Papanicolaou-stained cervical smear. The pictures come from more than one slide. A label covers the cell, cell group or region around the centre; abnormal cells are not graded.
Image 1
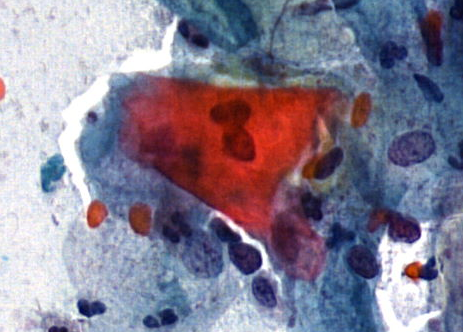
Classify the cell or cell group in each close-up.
Interpretation: abnormal cells (epithelial cell abnormality).
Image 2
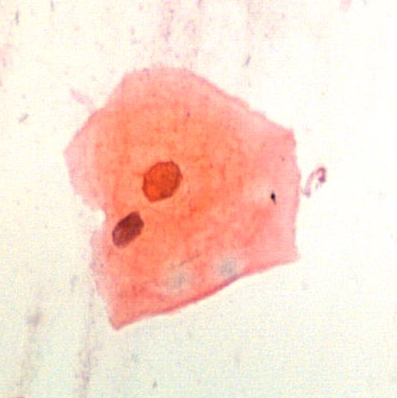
Normal cells (NILM).
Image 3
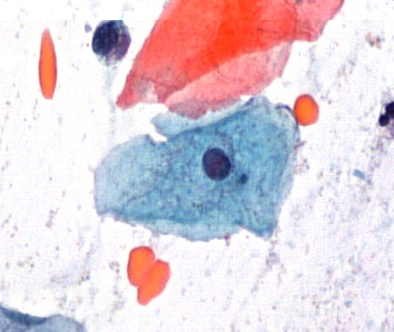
Read as normal cells (NILM).
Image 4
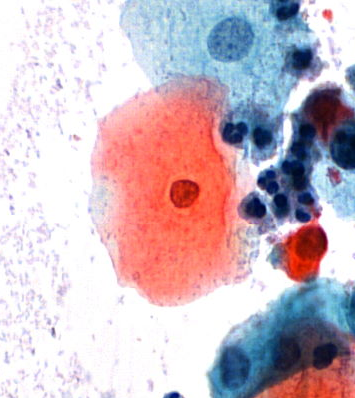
Interpretation: abnormal cells (epithelial cell abnormality).
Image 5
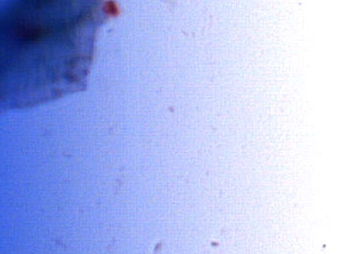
Seen here: unsuitable for assessment.
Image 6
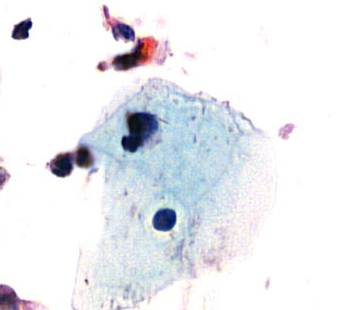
Read as normal cells (NILM).